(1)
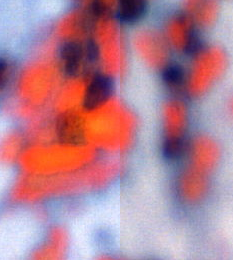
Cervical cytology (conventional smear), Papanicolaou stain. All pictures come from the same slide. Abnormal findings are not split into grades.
Interpretation: abnormal epithelial cells.
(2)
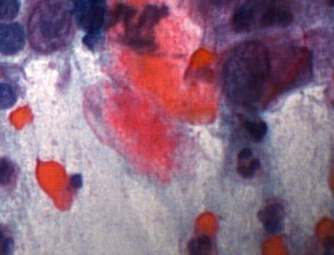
Read as abnormal epithelial cells.
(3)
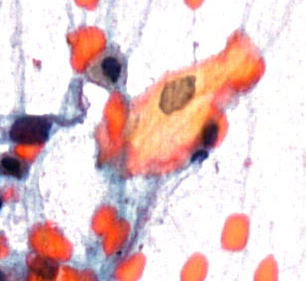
Abnormal epithelial cells.
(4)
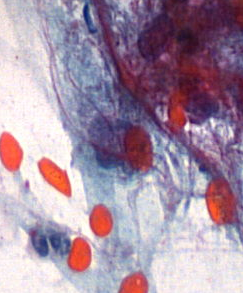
Classified as abnormal epithelial cells.
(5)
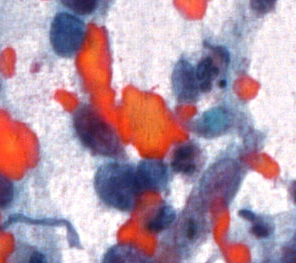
Seen here: abnormal epithelial cells.
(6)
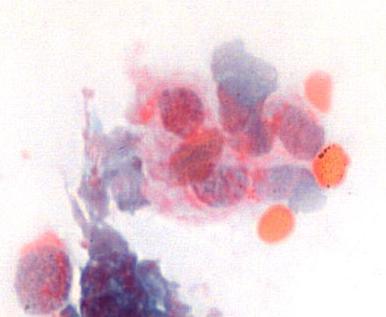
Interpretation: abnormal epithelial cells.